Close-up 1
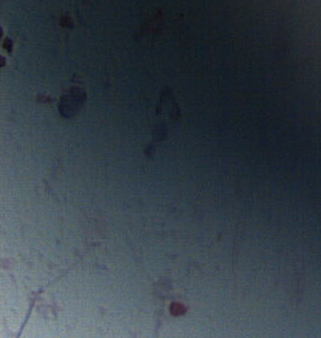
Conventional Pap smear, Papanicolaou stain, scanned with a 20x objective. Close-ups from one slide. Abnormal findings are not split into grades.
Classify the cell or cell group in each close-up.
Read as not suitable for evaluation.
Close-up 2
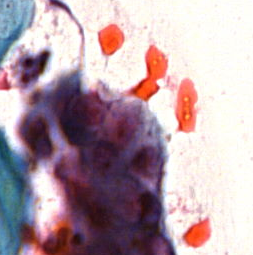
Classified as not suitable for evaluation.
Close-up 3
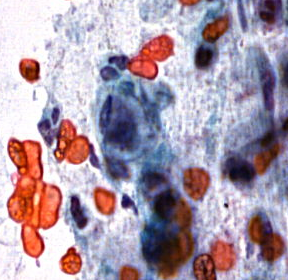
Abnormal cells (epithelial cell abnormality).
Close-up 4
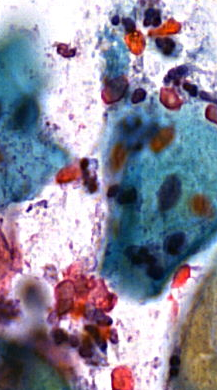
Seen here: not suitable for evaluation.
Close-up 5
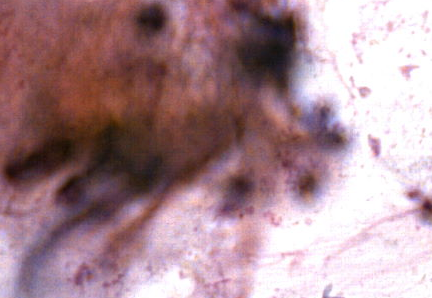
Classified as not suitable for evaluation.
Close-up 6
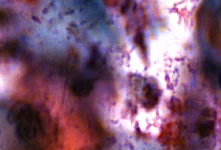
Seen here: not suitable for evaluation.
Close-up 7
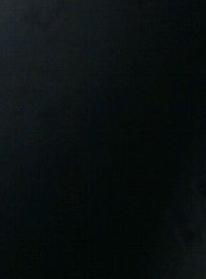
Read as not suitable for evaluation.
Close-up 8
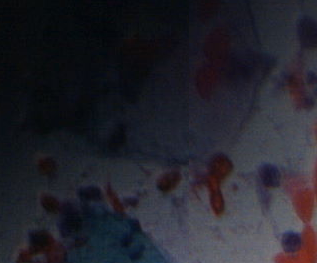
Read as not suitable for evaluation.